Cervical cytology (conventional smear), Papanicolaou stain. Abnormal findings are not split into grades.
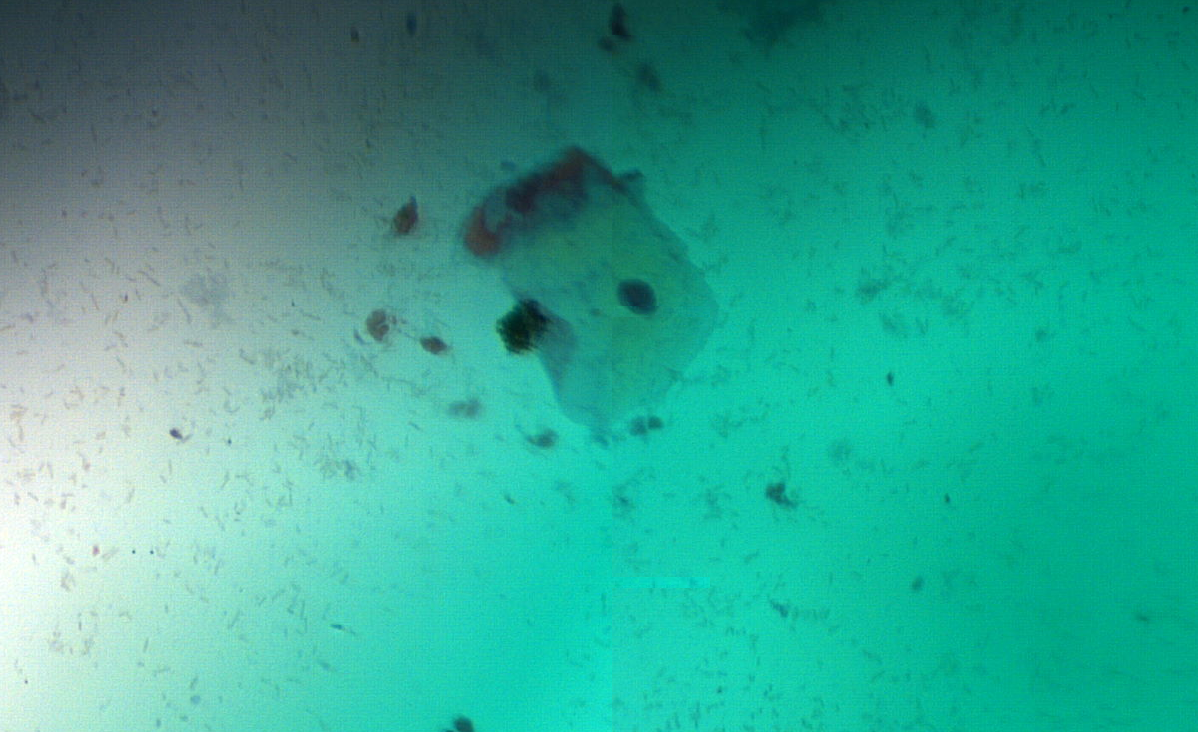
Classified as not suitable for evaluation.